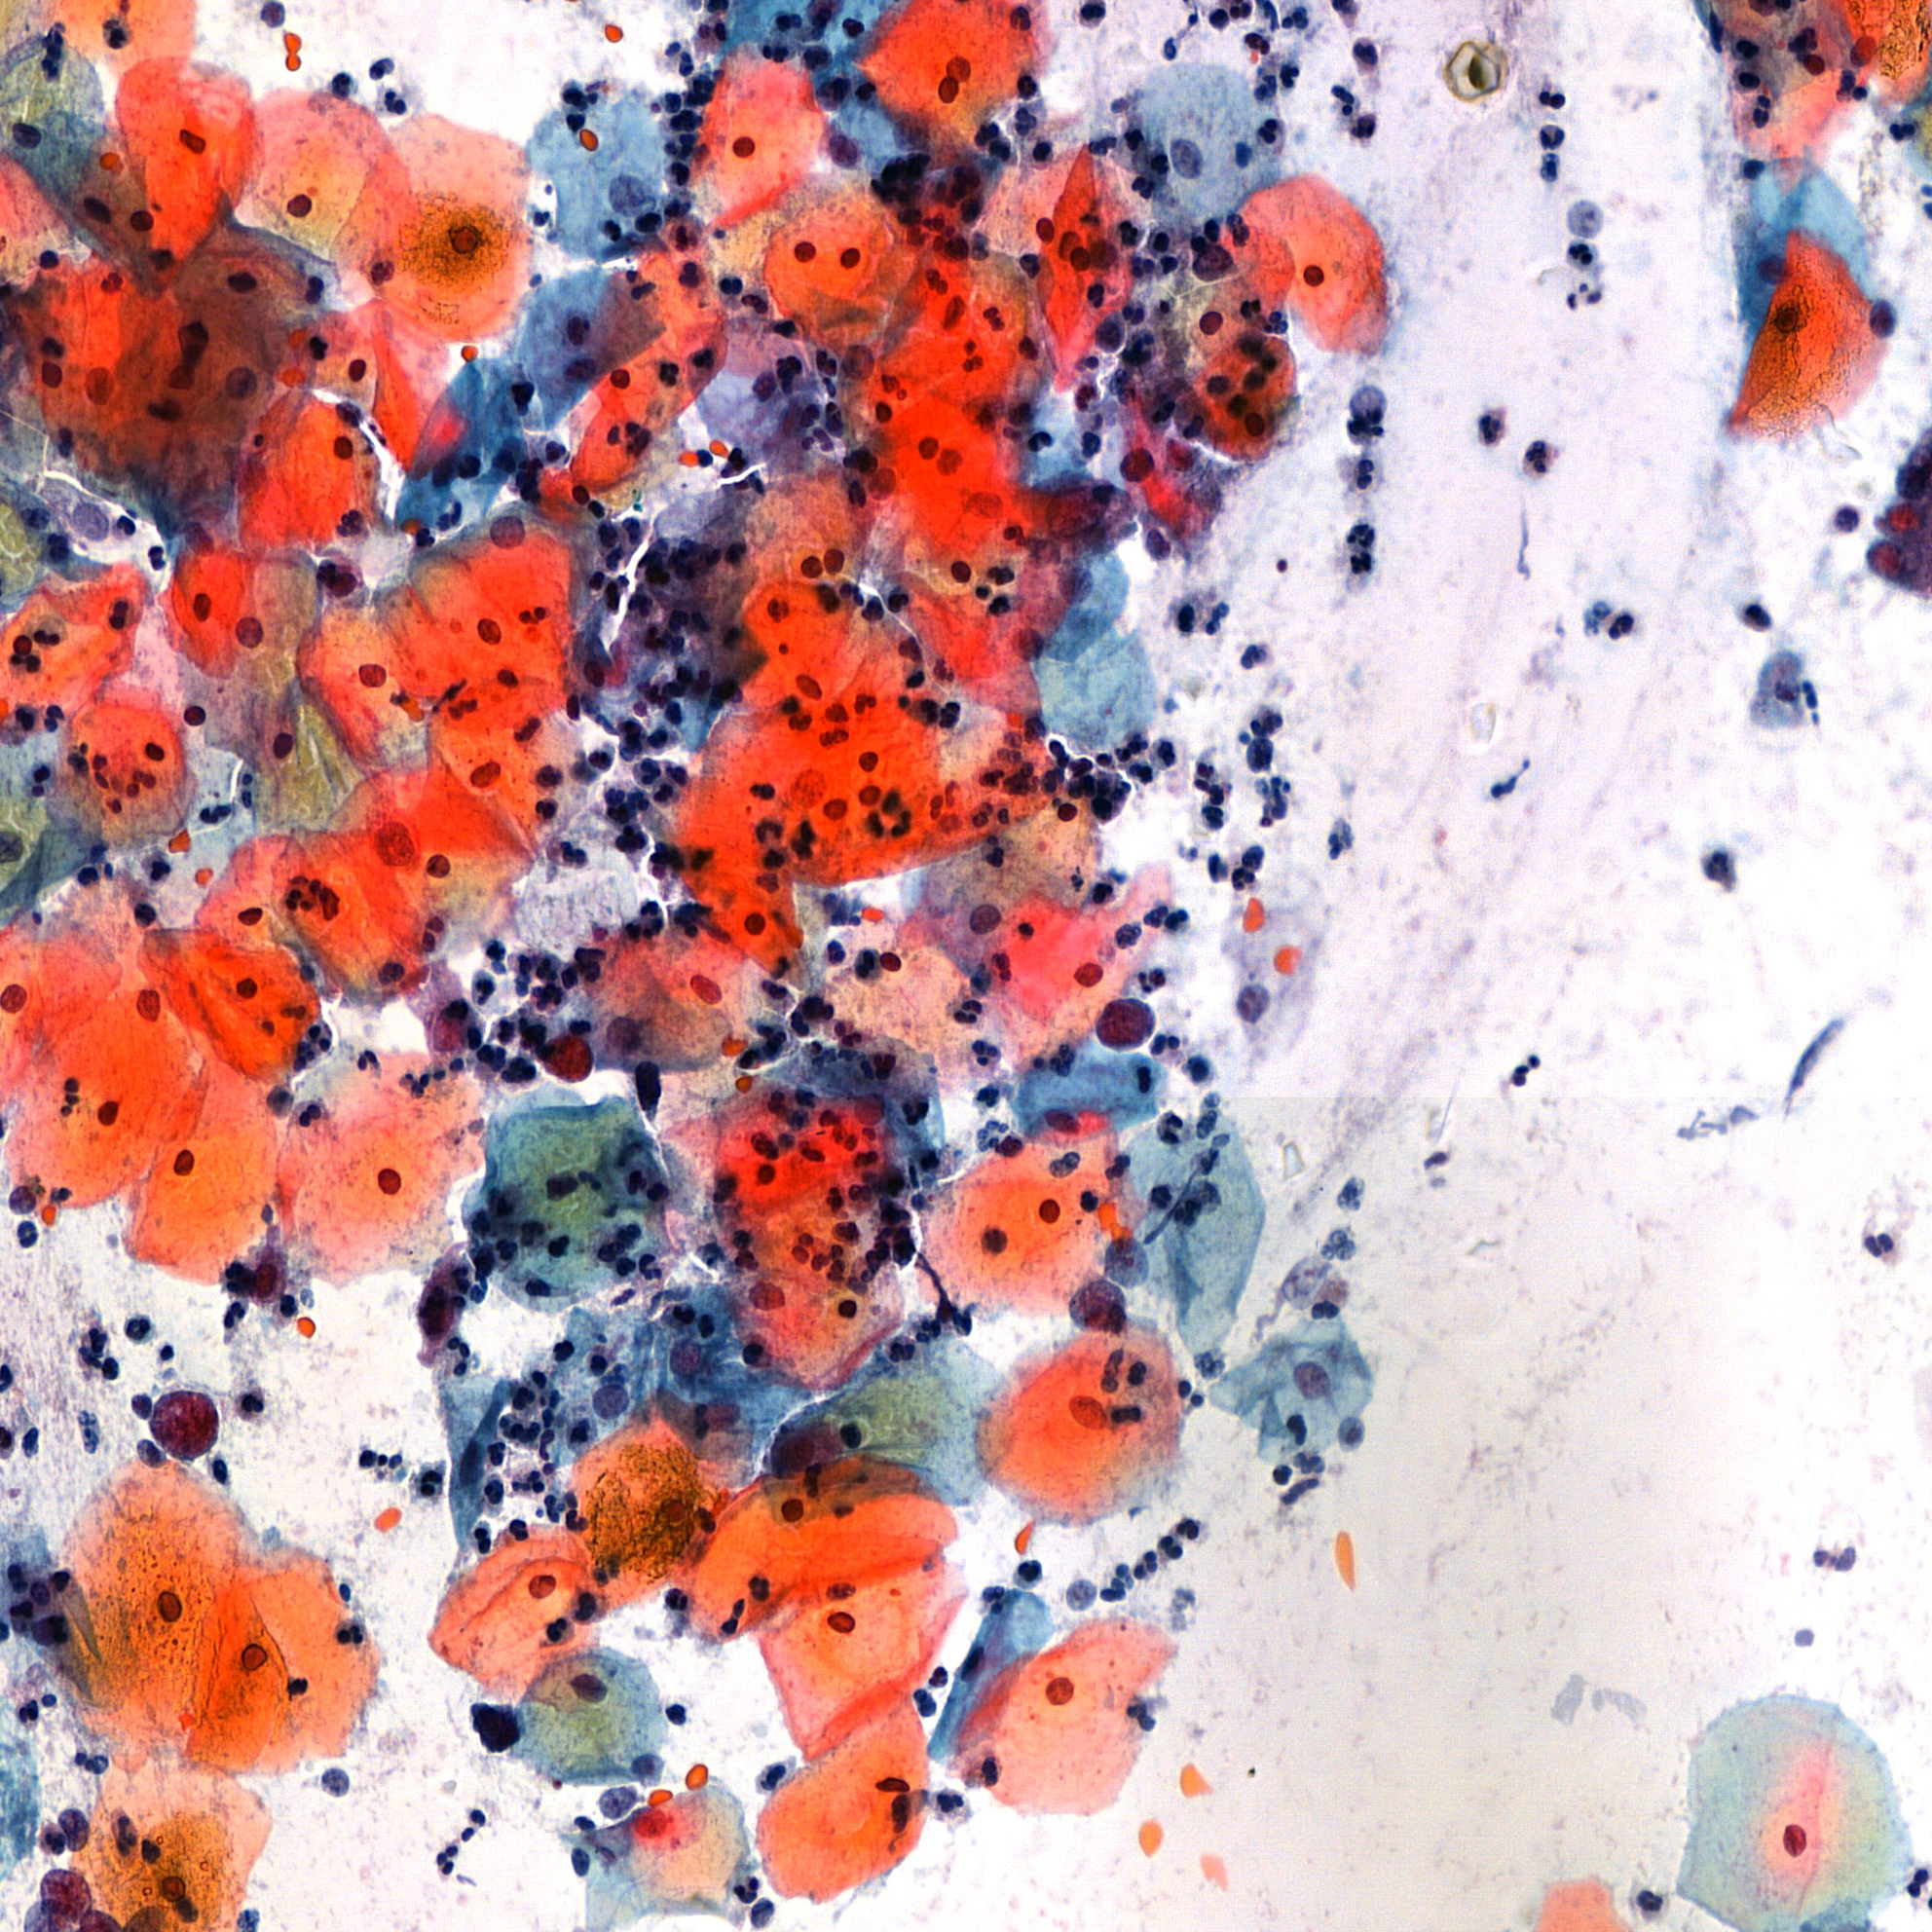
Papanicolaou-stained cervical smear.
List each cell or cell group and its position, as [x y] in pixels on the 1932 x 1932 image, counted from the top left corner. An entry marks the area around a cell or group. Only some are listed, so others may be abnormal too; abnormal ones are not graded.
- [1196 143]: normal cells (NILM)
- [612 170]: normal cells (NILM)
- [546 375]: normal cells (NILM)
- [858 396]: not interpretable
- [910 1385]: normal cells (NILM)
- [1298 1387]: normal cells (NILM)
- [580 1706]: normal cells (NILM)
- [1764 1766]: normal cells (NILM)